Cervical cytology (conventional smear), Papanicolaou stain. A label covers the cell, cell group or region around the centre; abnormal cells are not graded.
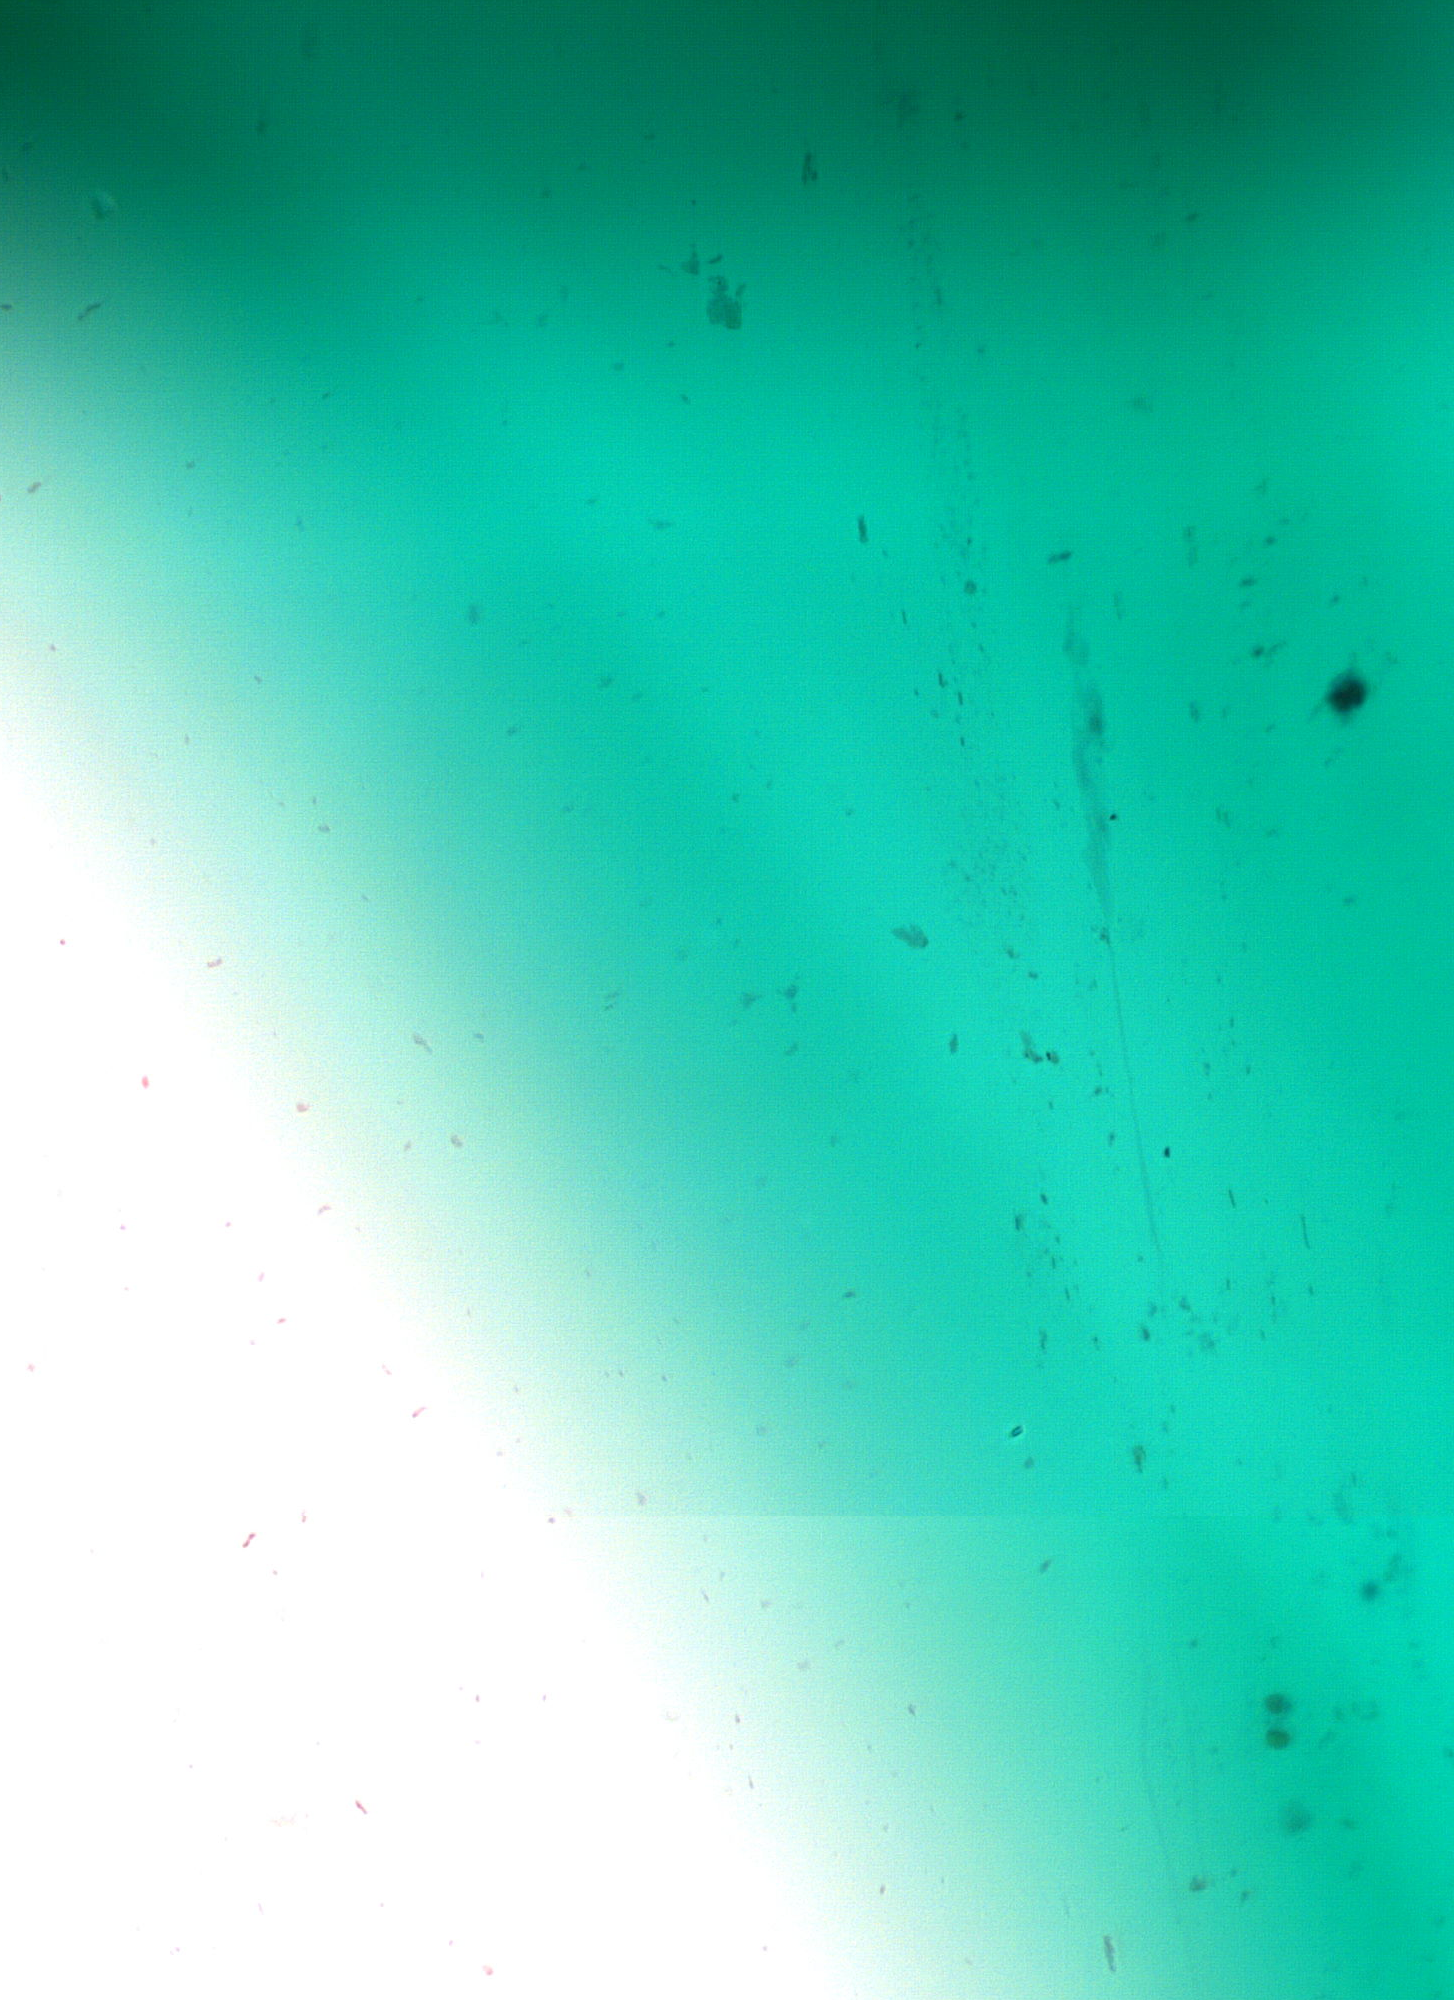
Unsuitable for assessment.